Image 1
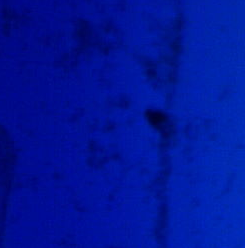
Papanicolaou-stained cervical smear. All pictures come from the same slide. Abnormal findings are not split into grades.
{"screening_result": "not interpretable"}
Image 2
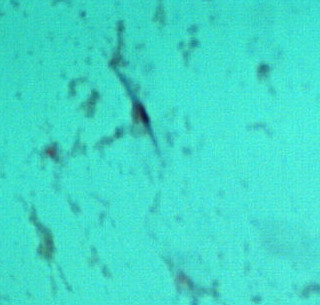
{"screening_result": "not interpretable"}
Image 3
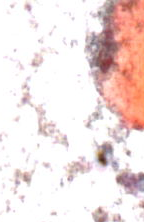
{"screening_result": "not interpretable"}
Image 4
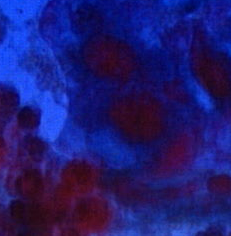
{"screening_result": "not interpretable"}
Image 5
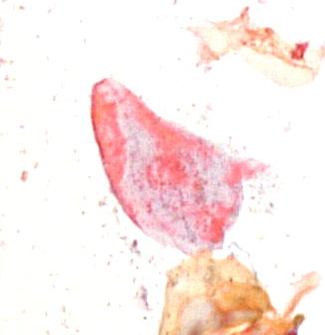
{"screening_result": "not interpretable"}
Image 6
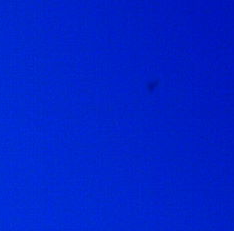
{"screening_result": "not interpretable"}
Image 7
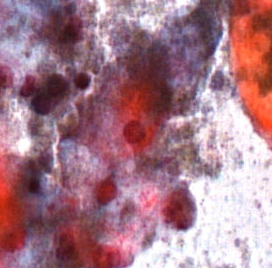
{"screening_result": "normal cells (NILM)"}
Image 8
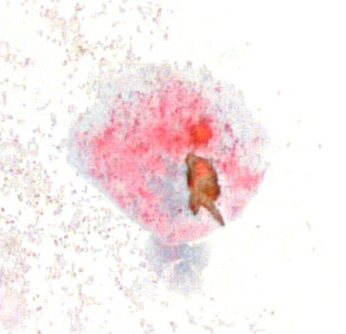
{"screening_result": "not interpretable"}